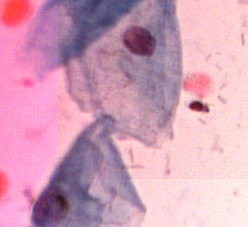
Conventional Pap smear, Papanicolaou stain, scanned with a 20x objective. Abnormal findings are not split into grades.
Read as normal cells (NILM).